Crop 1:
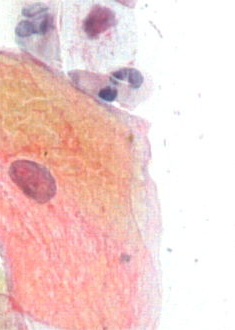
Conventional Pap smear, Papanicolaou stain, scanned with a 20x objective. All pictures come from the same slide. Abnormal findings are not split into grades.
Read as no epithelial abnormality (NILM).
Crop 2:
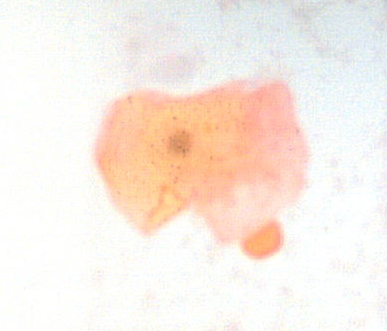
Classified as no epithelial abnormality (NILM).